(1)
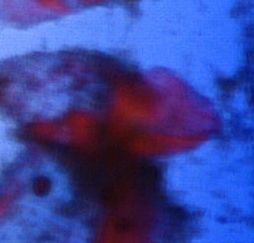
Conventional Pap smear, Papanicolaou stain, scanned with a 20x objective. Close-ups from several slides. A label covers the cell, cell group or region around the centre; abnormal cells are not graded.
Classified as not suitable for evaluation.
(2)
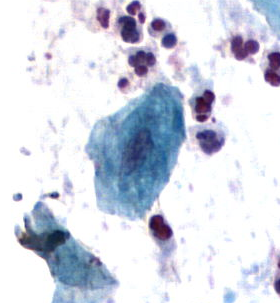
Interpretation: normal cells (NILM).
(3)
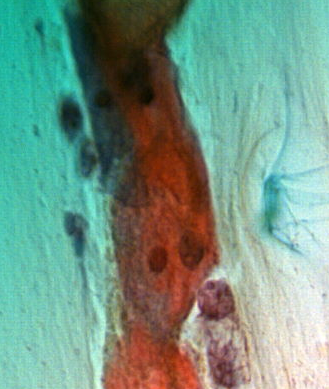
Read as normal cells (NILM).